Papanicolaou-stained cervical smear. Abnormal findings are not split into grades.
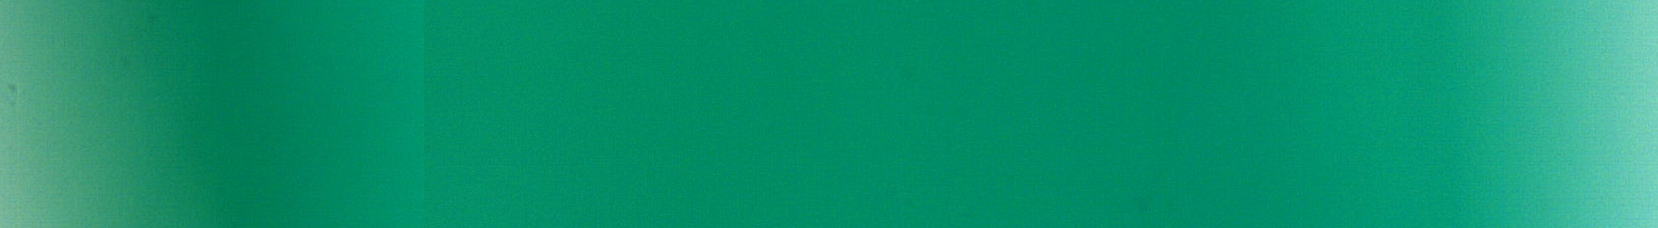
Screening result: not suitable for evaluation